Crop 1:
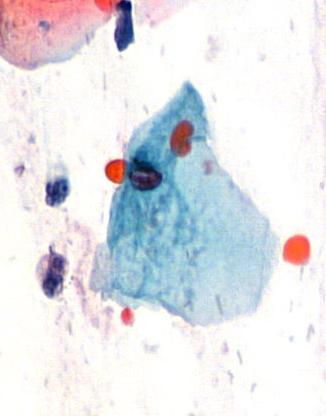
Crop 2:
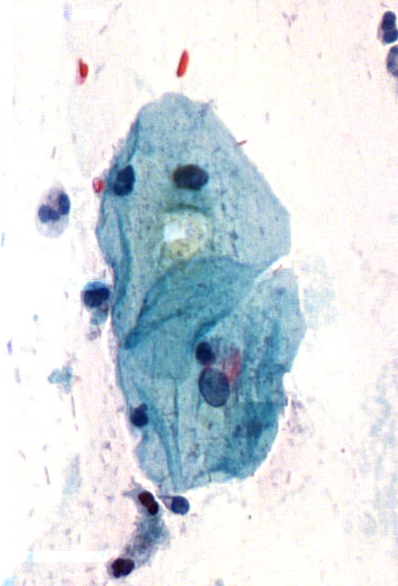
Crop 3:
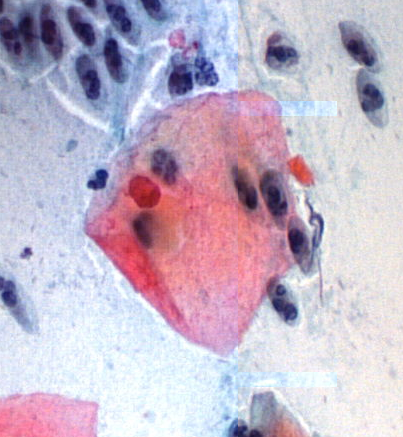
Digitized Pap smear, conventional preparation.
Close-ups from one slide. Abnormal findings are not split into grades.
{"crop_1": "normal cells (NILM)", "crop_2": "normal cells (NILM)", "crop_3": "normal cells (NILM)"}